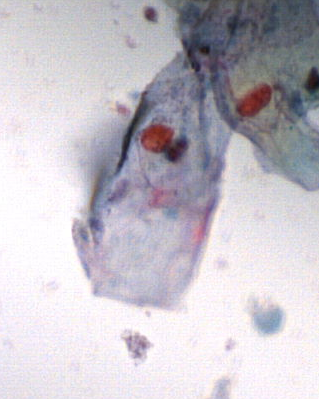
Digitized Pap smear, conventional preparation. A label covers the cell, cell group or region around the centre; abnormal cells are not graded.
Screening result: no epithelial abnormality (NILM)